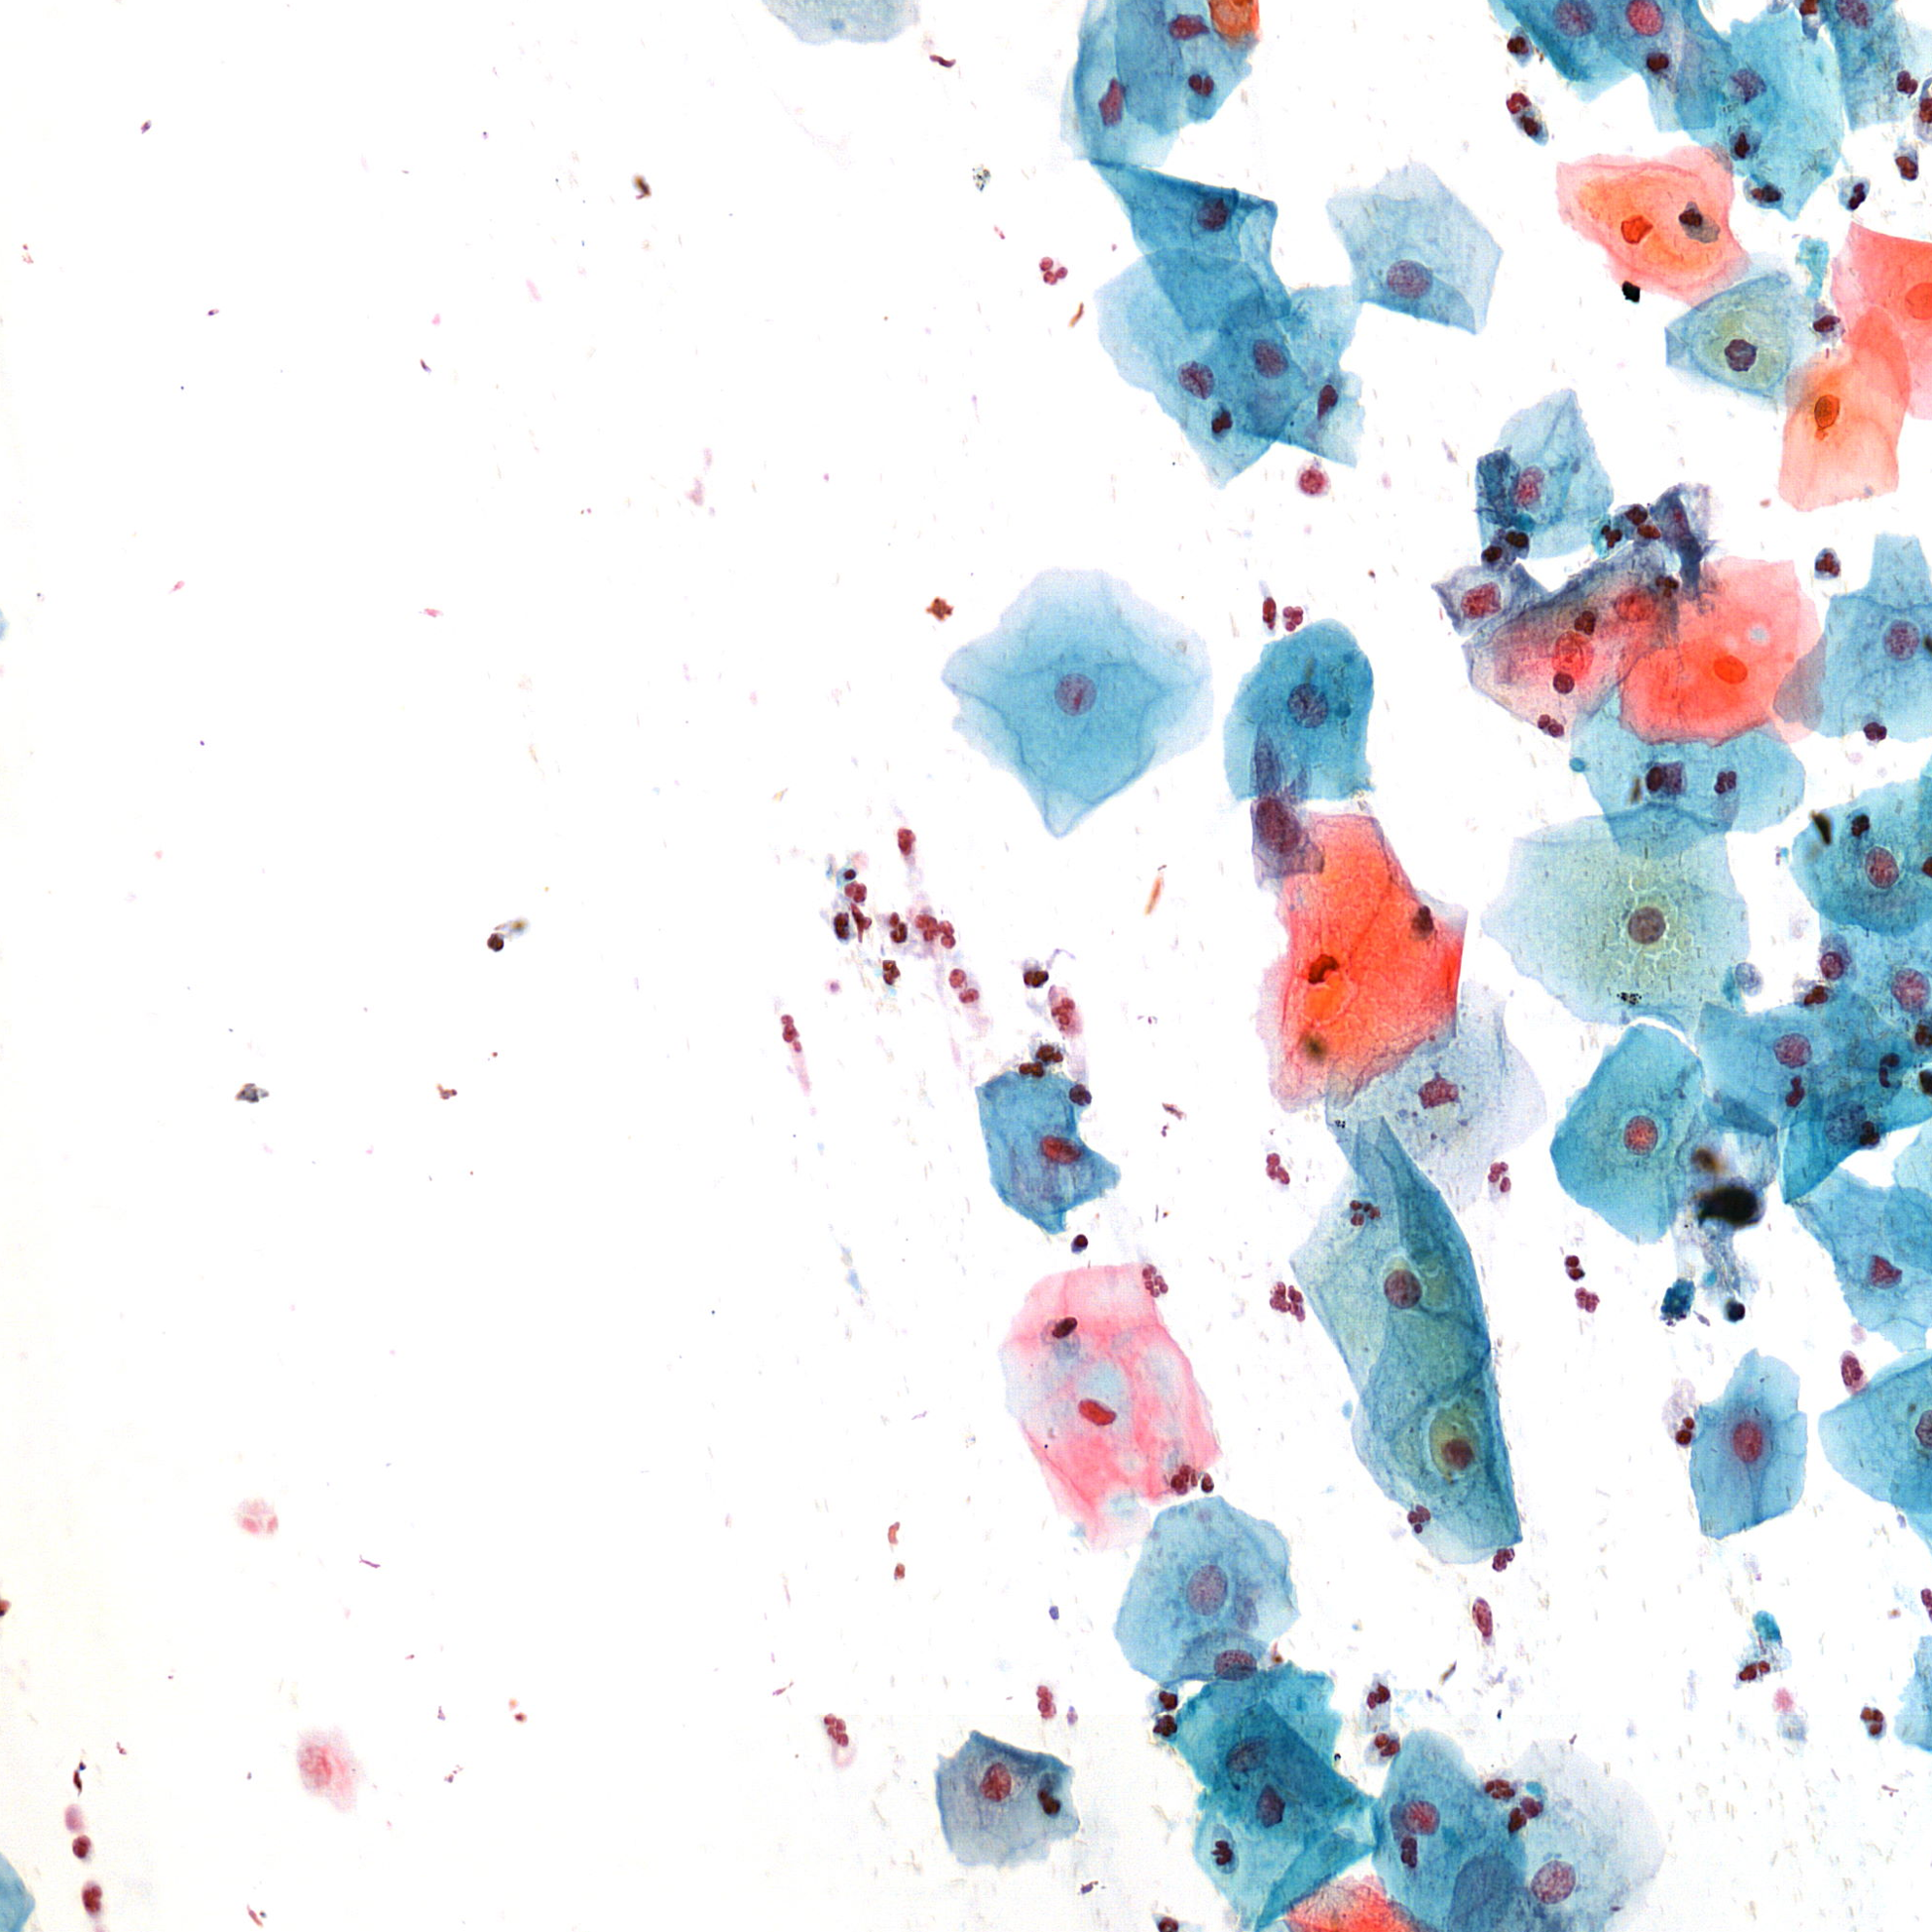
Conventional Pap smear, Papanicolaou stain, scanned with a 20x objective.
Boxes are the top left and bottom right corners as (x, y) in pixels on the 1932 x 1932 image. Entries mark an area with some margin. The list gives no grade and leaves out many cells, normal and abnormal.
Abnormal epithelial cells at (1136, 532), (1464, 899)
Normal cells (NILM) at (1733, 1263), (1932, 1621)